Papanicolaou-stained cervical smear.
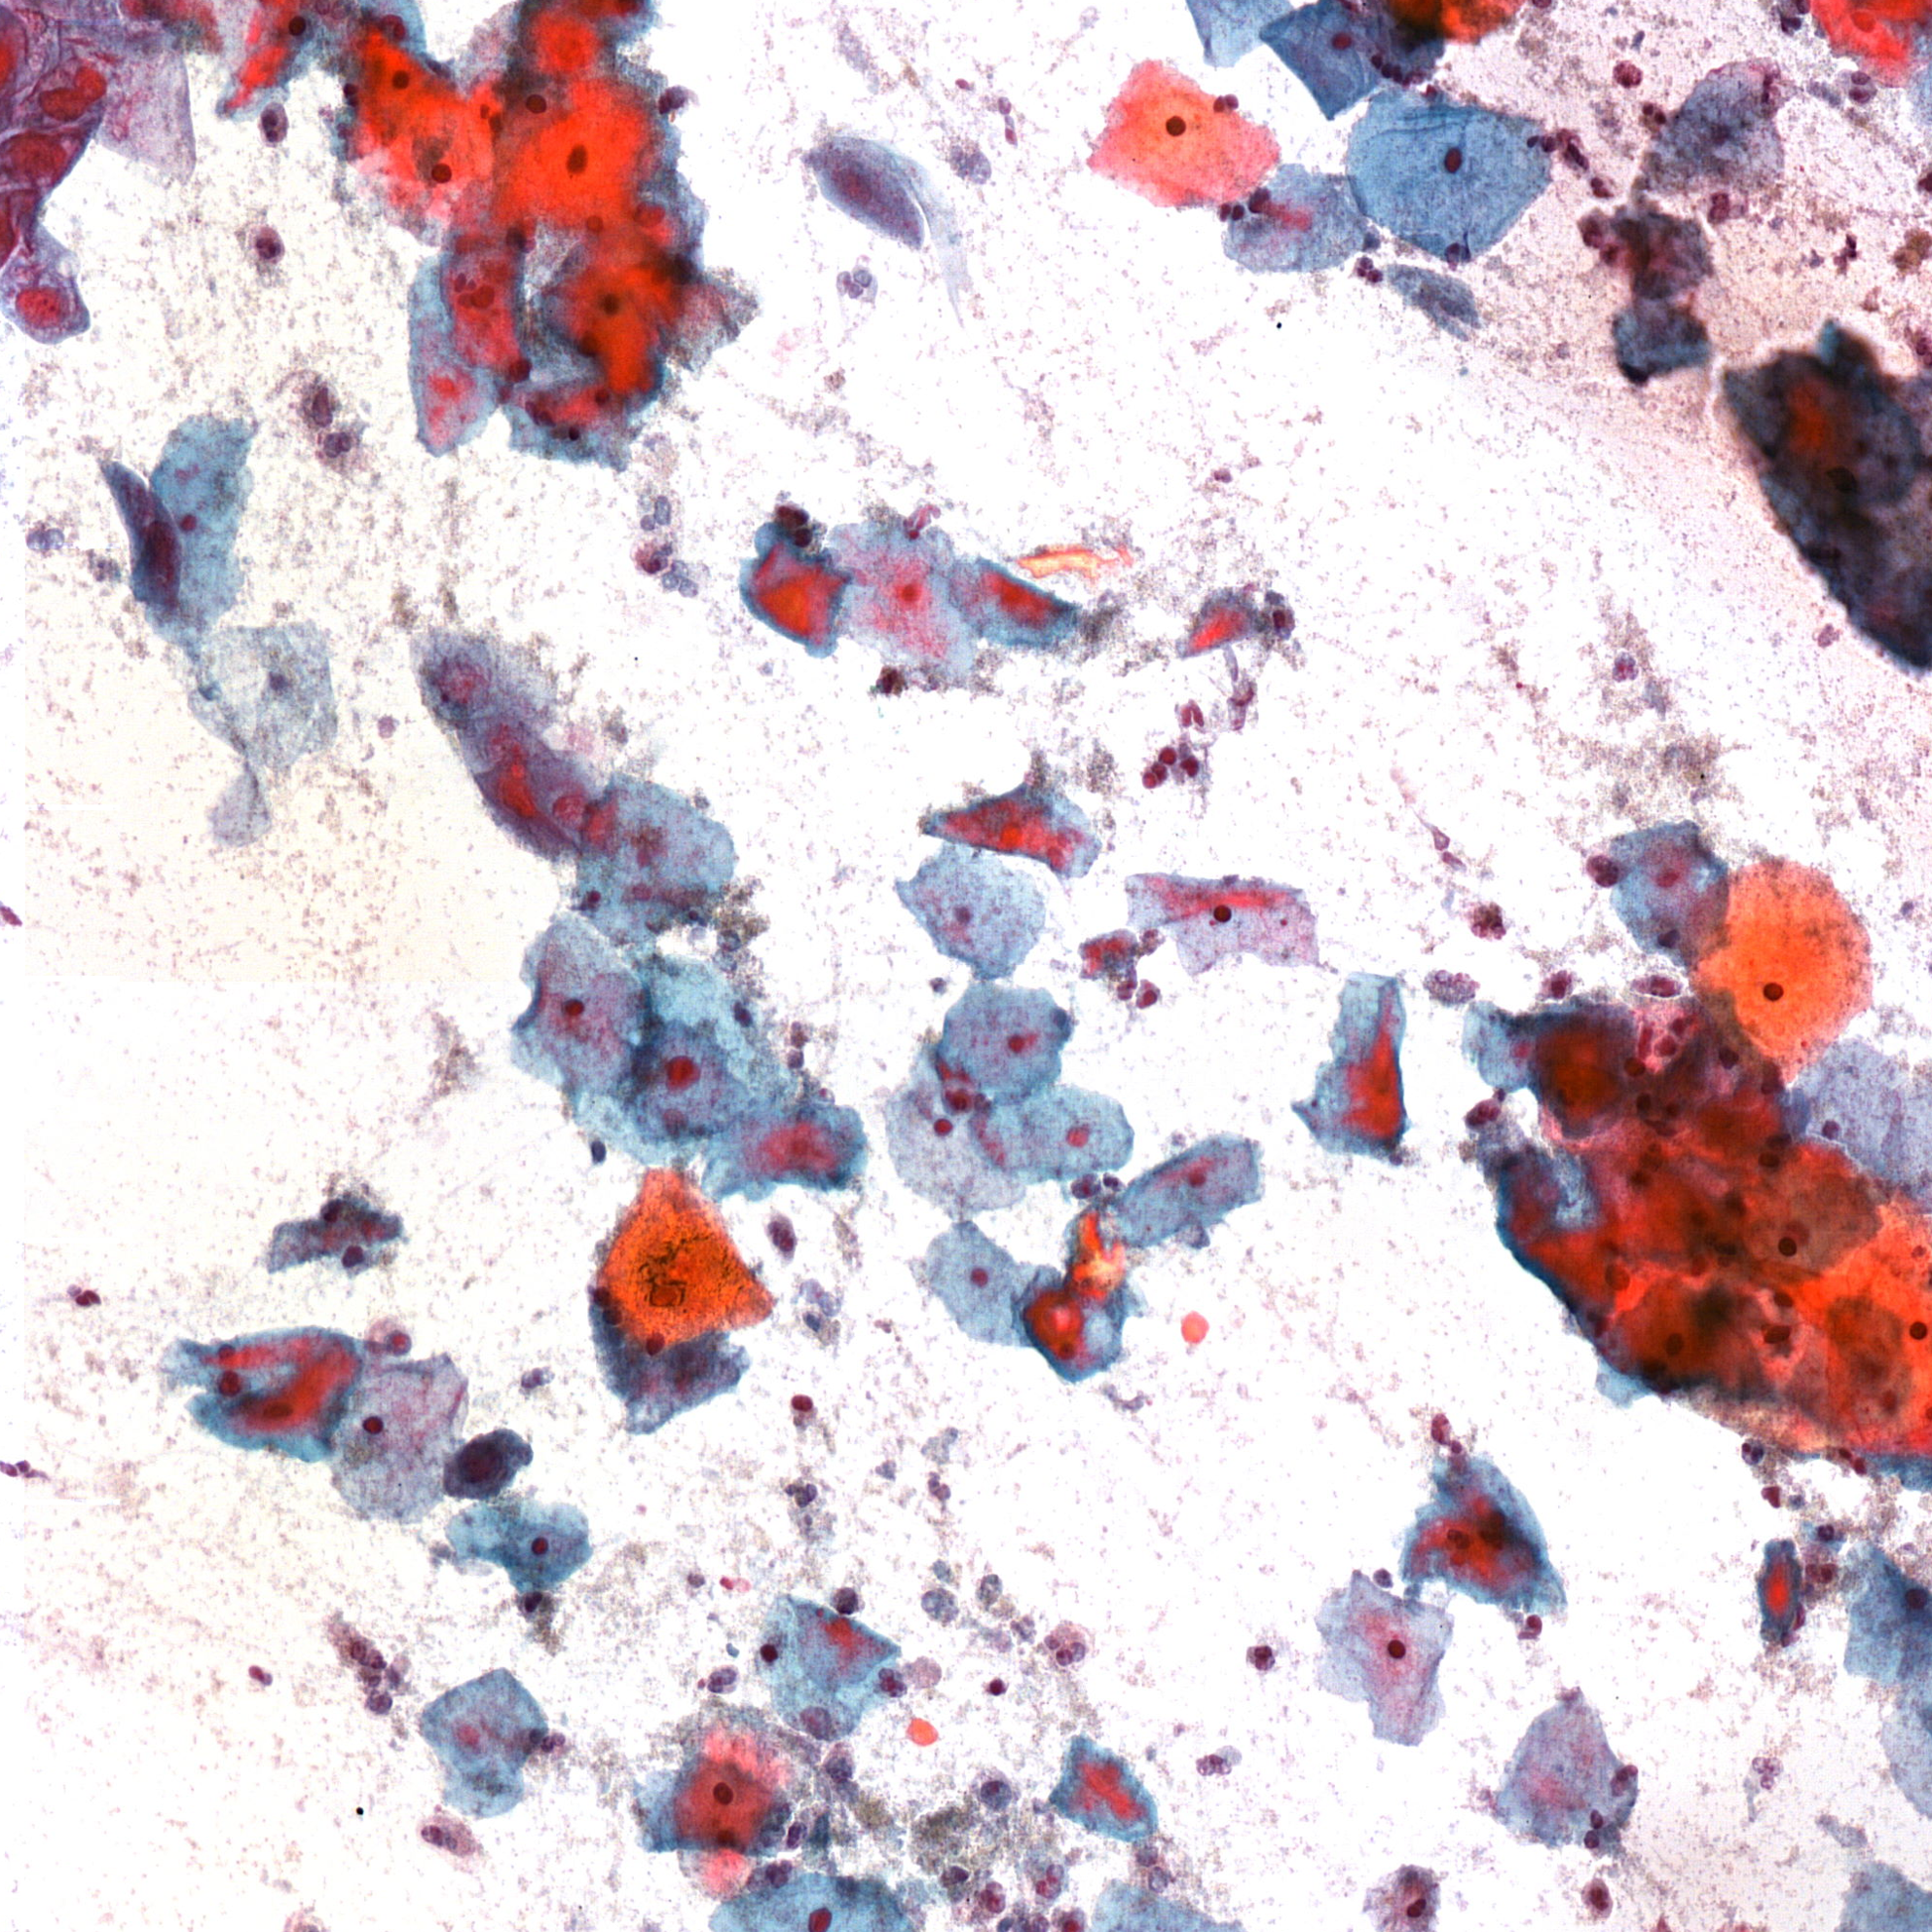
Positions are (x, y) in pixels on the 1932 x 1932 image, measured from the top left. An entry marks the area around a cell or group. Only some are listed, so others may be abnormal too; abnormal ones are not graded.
Normal cells (NILM): (1231, 926); (675, 1295); (830, 1668); (491, 1751); (716, 1797)
Not suitable for evaluation: (128, 15); (1877, 47); (1469, 315); (180, 526); (1892, 1642); (776, 1908)